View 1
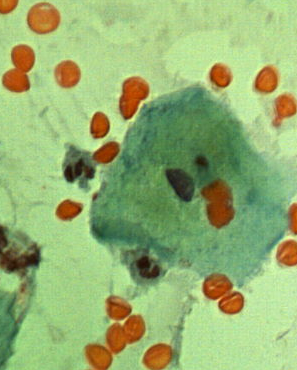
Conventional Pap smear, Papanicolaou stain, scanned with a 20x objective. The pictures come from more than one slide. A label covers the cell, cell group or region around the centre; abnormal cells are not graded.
Classified as negative for intraepithelial lesion or malignancy (NILM).
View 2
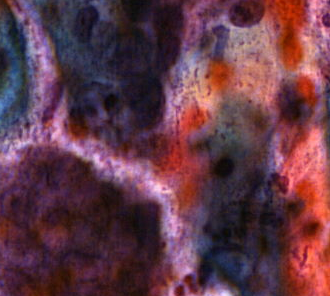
Read as unsuitable for assessment.
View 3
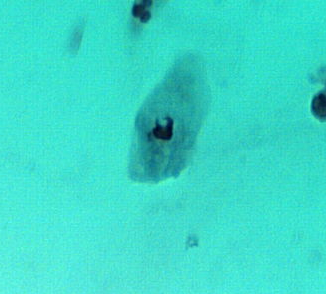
Negative for intraepithelial lesion or malignancy (NILM).
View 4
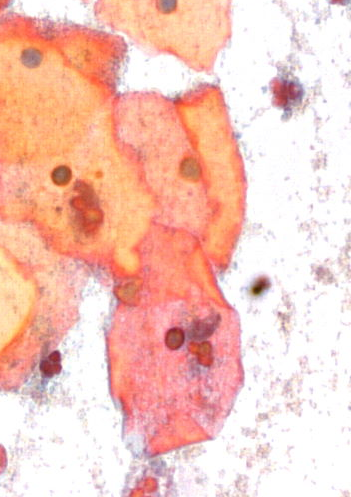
Classified as negative for intraepithelial lesion or malignancy (NILM).
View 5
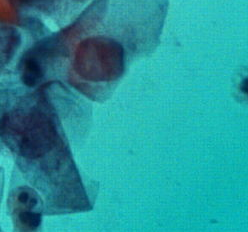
Abnormal cells (epithelial cell abnormality).
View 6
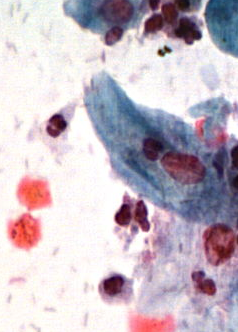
Read as negative for intraepithelial lesion or malignancy (NILM).
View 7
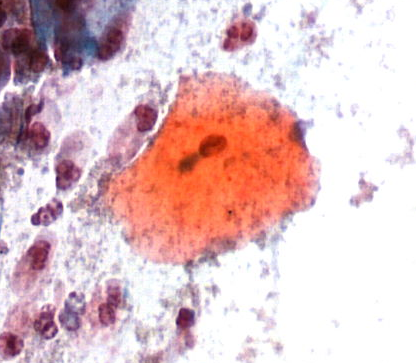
Read as negative for intraepithelial lesion or malignancy (NILM).
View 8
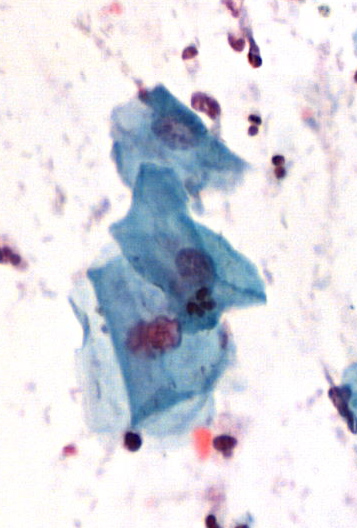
Classified as abnormal cells (epithelial cell abnormality).